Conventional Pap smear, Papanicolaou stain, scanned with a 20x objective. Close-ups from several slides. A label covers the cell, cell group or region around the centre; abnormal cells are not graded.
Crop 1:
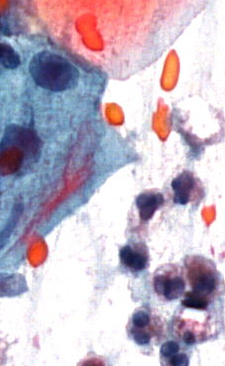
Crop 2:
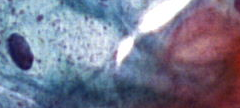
Crop 1: abnormal epithelial cells
Crop 2: not interpretable